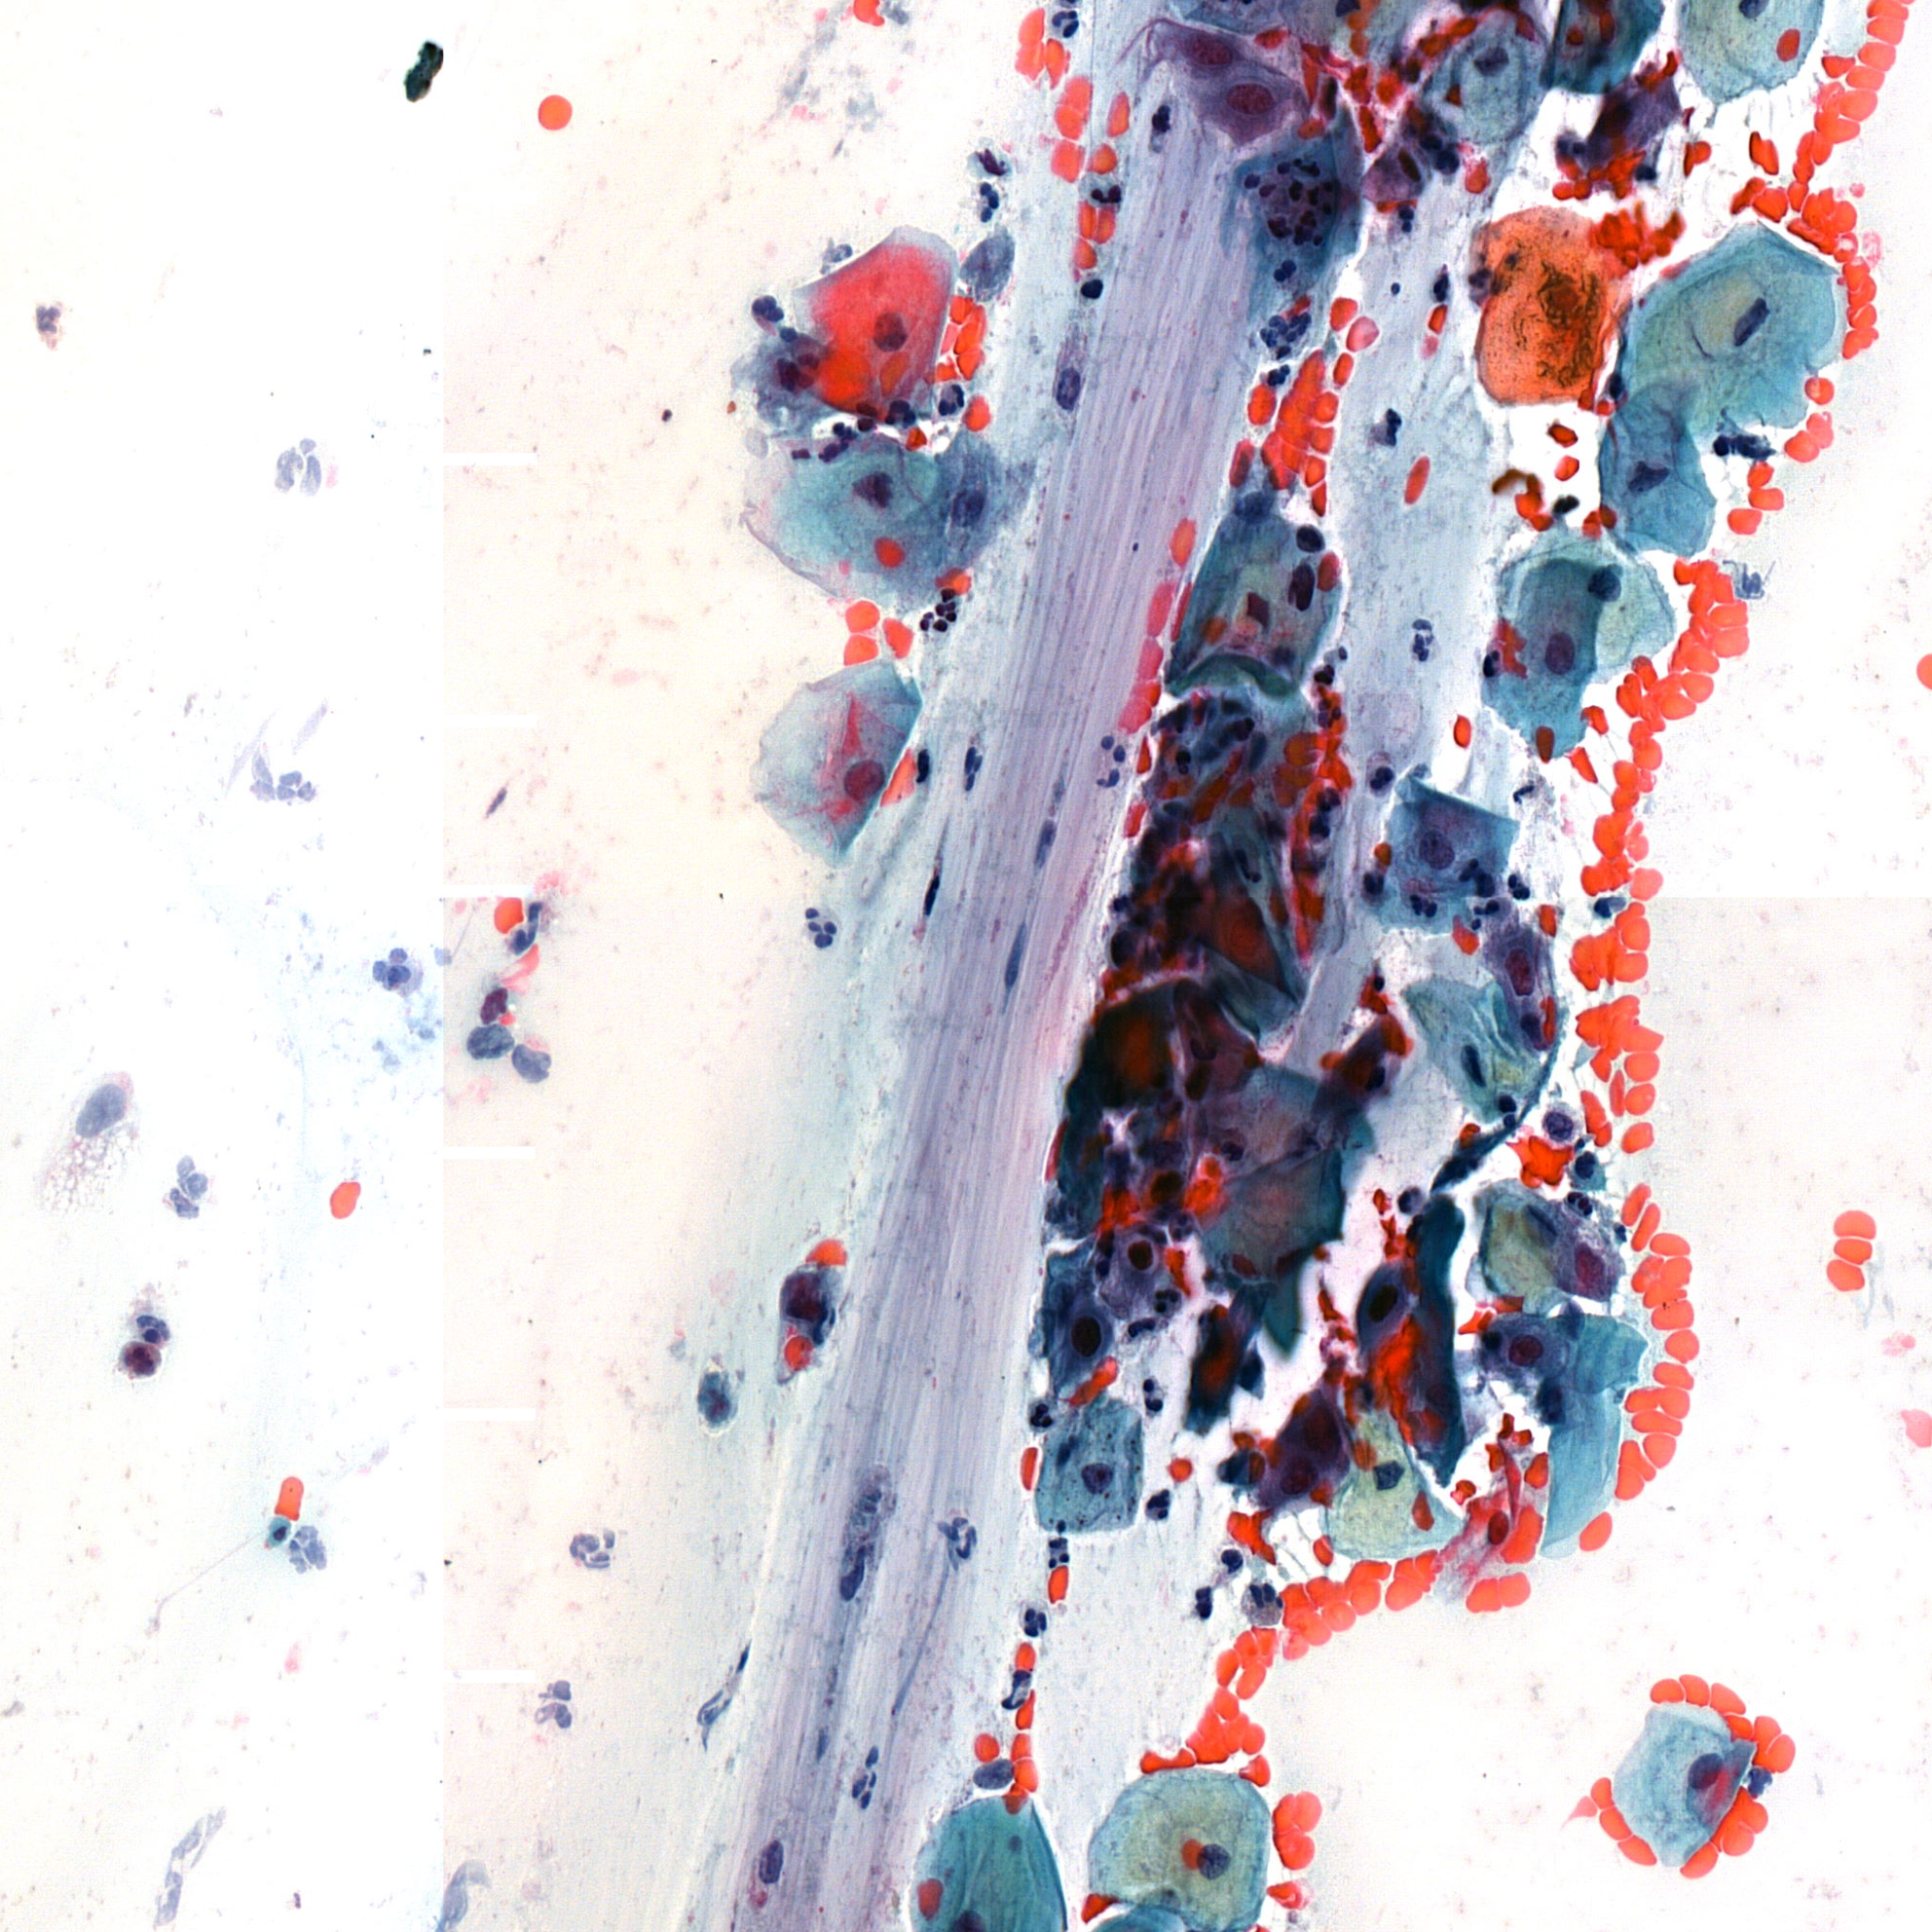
Cervical cytology (conventional smear), Papanicolaou stain.
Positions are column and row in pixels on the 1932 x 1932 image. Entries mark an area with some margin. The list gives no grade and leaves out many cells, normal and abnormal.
1. Normal cells (NILM): column 1593, row 42
2. Abnormal cells (epithelial cell abnormality): column 1277, row 199
3. Normal cells (NILM): column 1250, row 553
4. Normal cells (NILM): column 1408, row 555
5. Abnormal cells (epithelial cell abnormality): column 1102, row 1304
6. Abnormal cells (epithelial cell abnormality): column 1562, row 1369
7. Normal cells (NILM): column 1096, row 1475
8. Normal cells (NILM): column 1686, row 1787
9. Normal cells (NILM): column 1175, row 1853